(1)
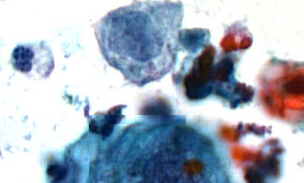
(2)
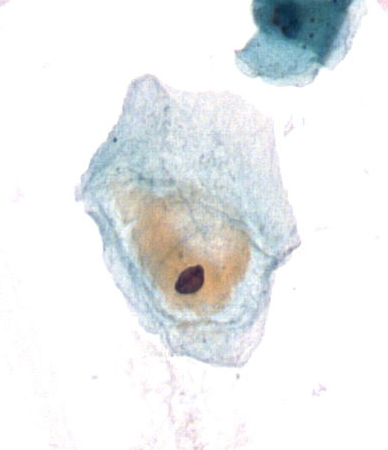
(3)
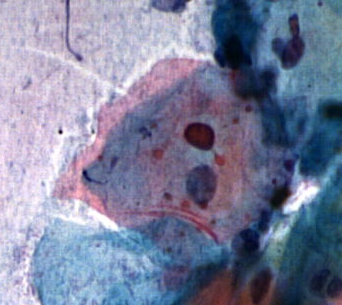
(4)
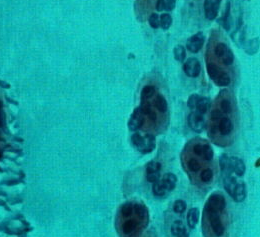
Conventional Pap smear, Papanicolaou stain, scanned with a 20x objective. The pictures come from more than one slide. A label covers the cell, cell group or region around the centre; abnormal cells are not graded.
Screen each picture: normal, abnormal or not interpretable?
Image 1: abnormal epithelial cells
Image 2: no epithelial abnormality (NILM)
Image 3: no epithelial abnormality (NILM)
Image 4: unsuitable for assessment